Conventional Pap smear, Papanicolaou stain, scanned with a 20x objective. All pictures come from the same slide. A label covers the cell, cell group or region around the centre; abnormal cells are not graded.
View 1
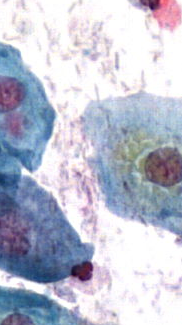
Interpretation: unsuitable for assessment.
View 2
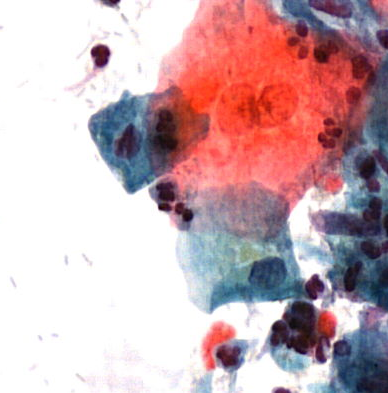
Classified as abnormal epithelial cells.
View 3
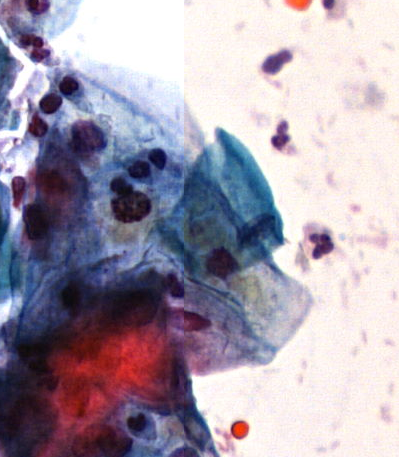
Normal cells (NILM).